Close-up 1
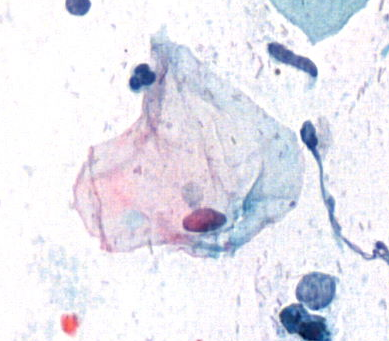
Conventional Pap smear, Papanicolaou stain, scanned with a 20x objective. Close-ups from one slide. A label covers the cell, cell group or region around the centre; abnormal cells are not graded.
Read as no epithelial abnormality (NILM).
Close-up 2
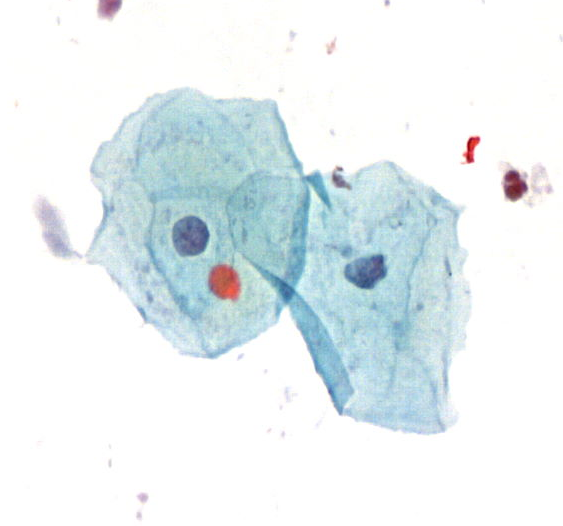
Seen here: no epithelial abnormality (NILM).
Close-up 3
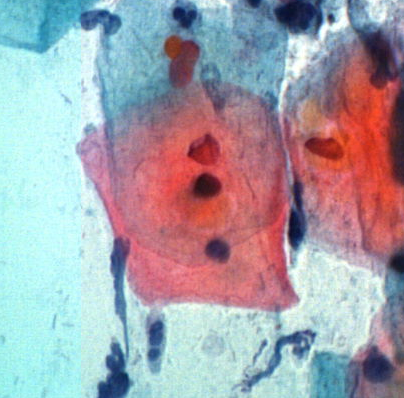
Classified as no epithelial abnormality (NILM).
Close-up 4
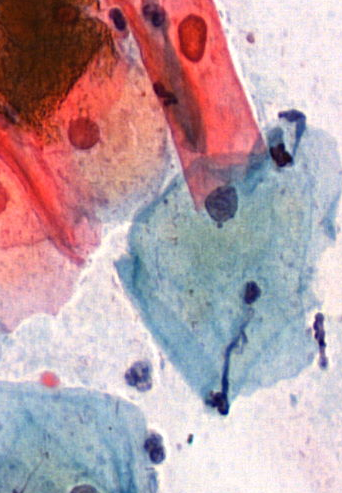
Seen here: no epithelial abnormality (NILM).